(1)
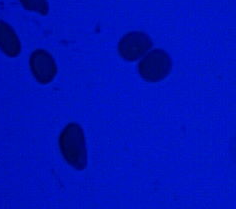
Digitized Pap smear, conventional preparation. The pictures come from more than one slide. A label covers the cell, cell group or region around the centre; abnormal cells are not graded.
Screening result: unsuitable for assessment
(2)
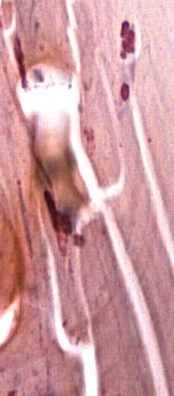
Screening result: unsuitable for assessment
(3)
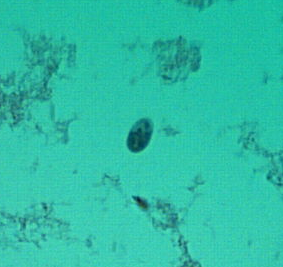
Screening result: unsuitable for assessment
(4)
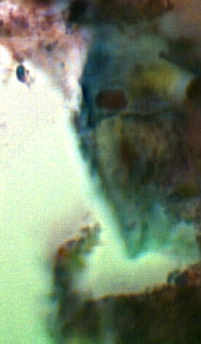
Screening result: negative for intraepithelial lesion or malignancy (NILM)